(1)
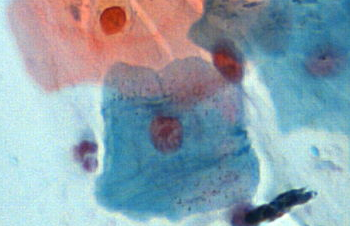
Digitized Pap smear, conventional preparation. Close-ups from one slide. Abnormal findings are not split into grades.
Seen here: normal cells (NILM).
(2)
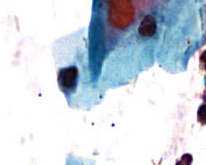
Seen here: normal cells (NILM).
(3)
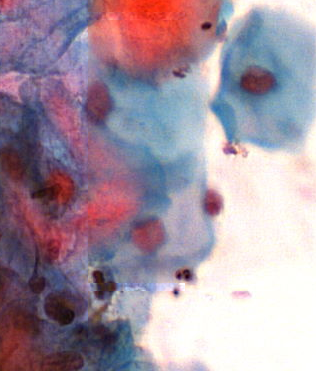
Interpretation: normal cells (NILM).
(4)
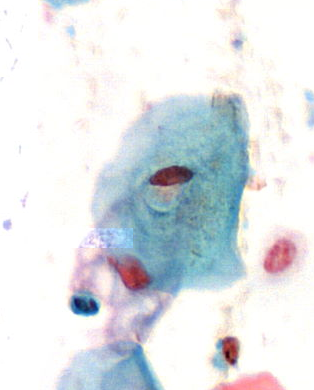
Normal cells (NILM).